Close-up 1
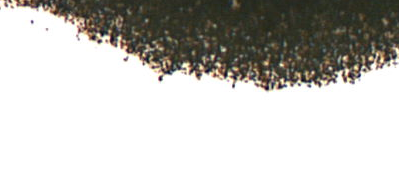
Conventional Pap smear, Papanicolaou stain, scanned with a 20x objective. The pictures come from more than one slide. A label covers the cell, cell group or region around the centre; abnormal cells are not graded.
Seen here: not interpretable.
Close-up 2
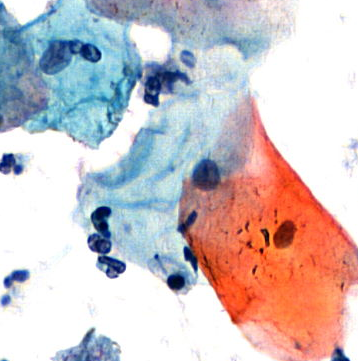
Classified as normal cells (NILM).
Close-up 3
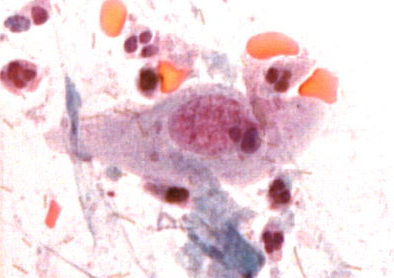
Interpretation: abnormal cells (epithelial cell abnormality).